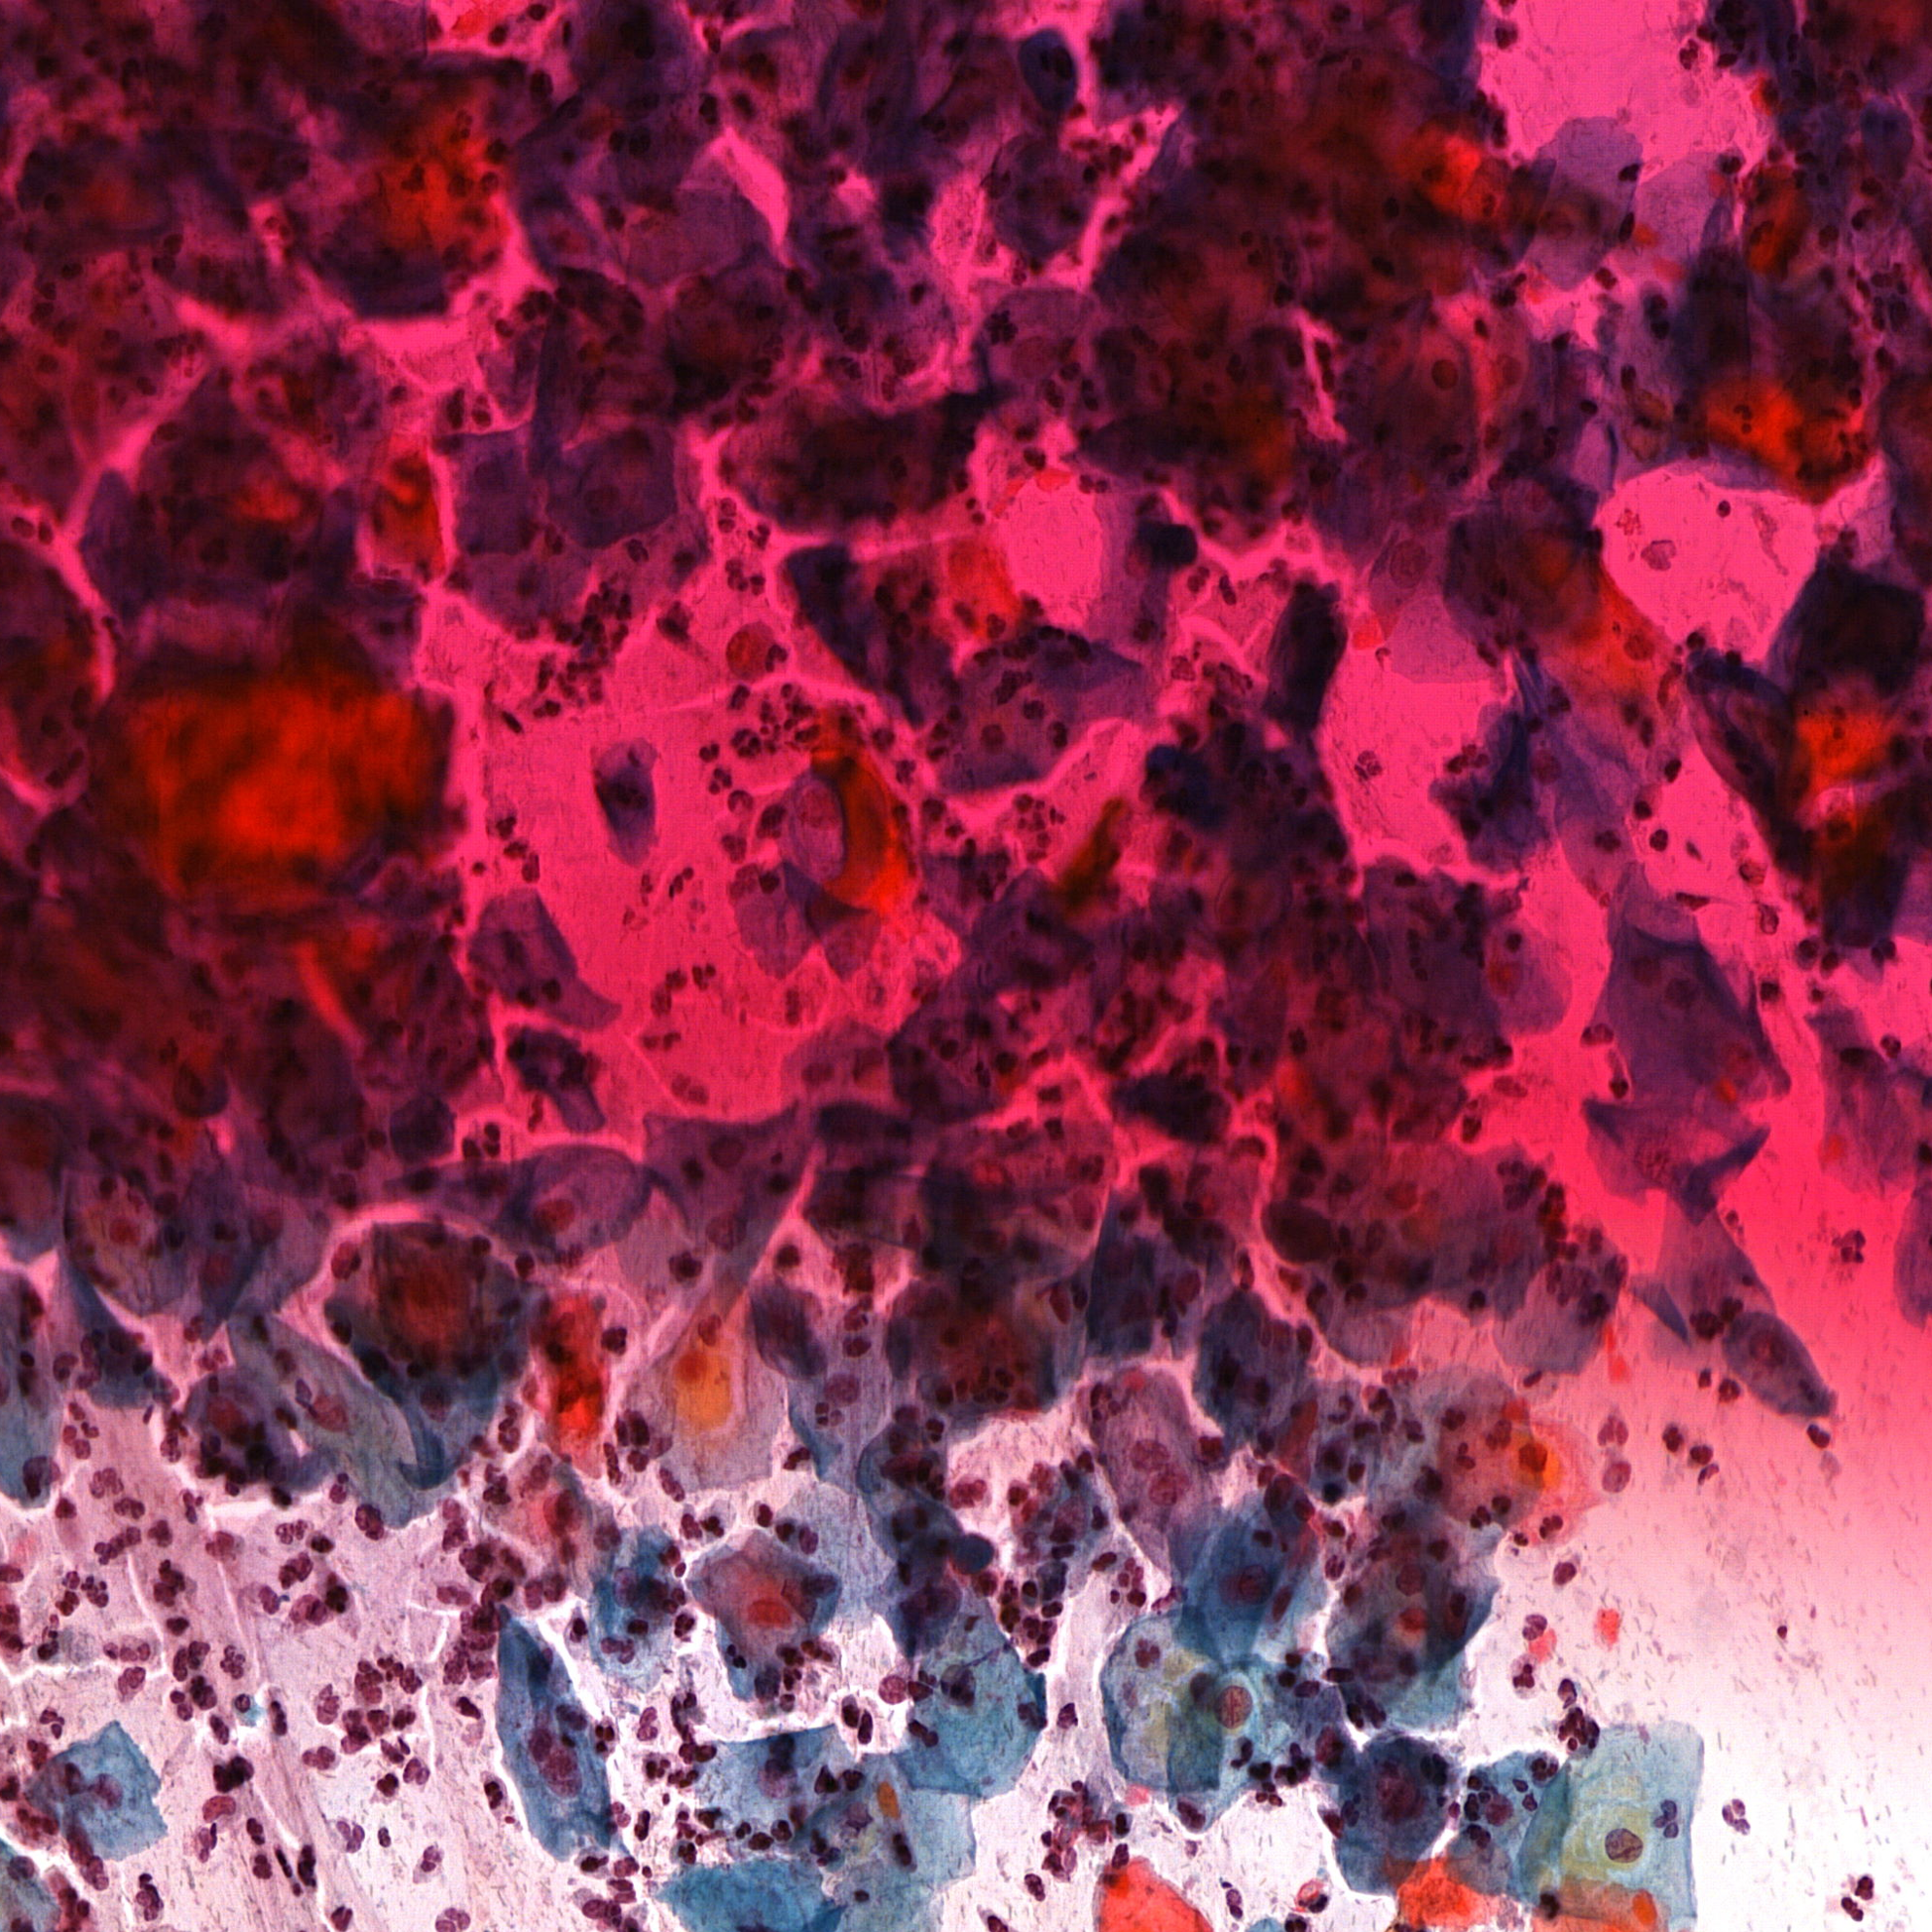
Conventional Pap smear, Papanicolaou stain, scanned with a 20x objective.
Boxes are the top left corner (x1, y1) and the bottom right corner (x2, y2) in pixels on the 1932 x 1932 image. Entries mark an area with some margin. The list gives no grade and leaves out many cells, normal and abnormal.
1. Normal cells (NILM): x1=0, y1=1644, x2=244, y2=1931